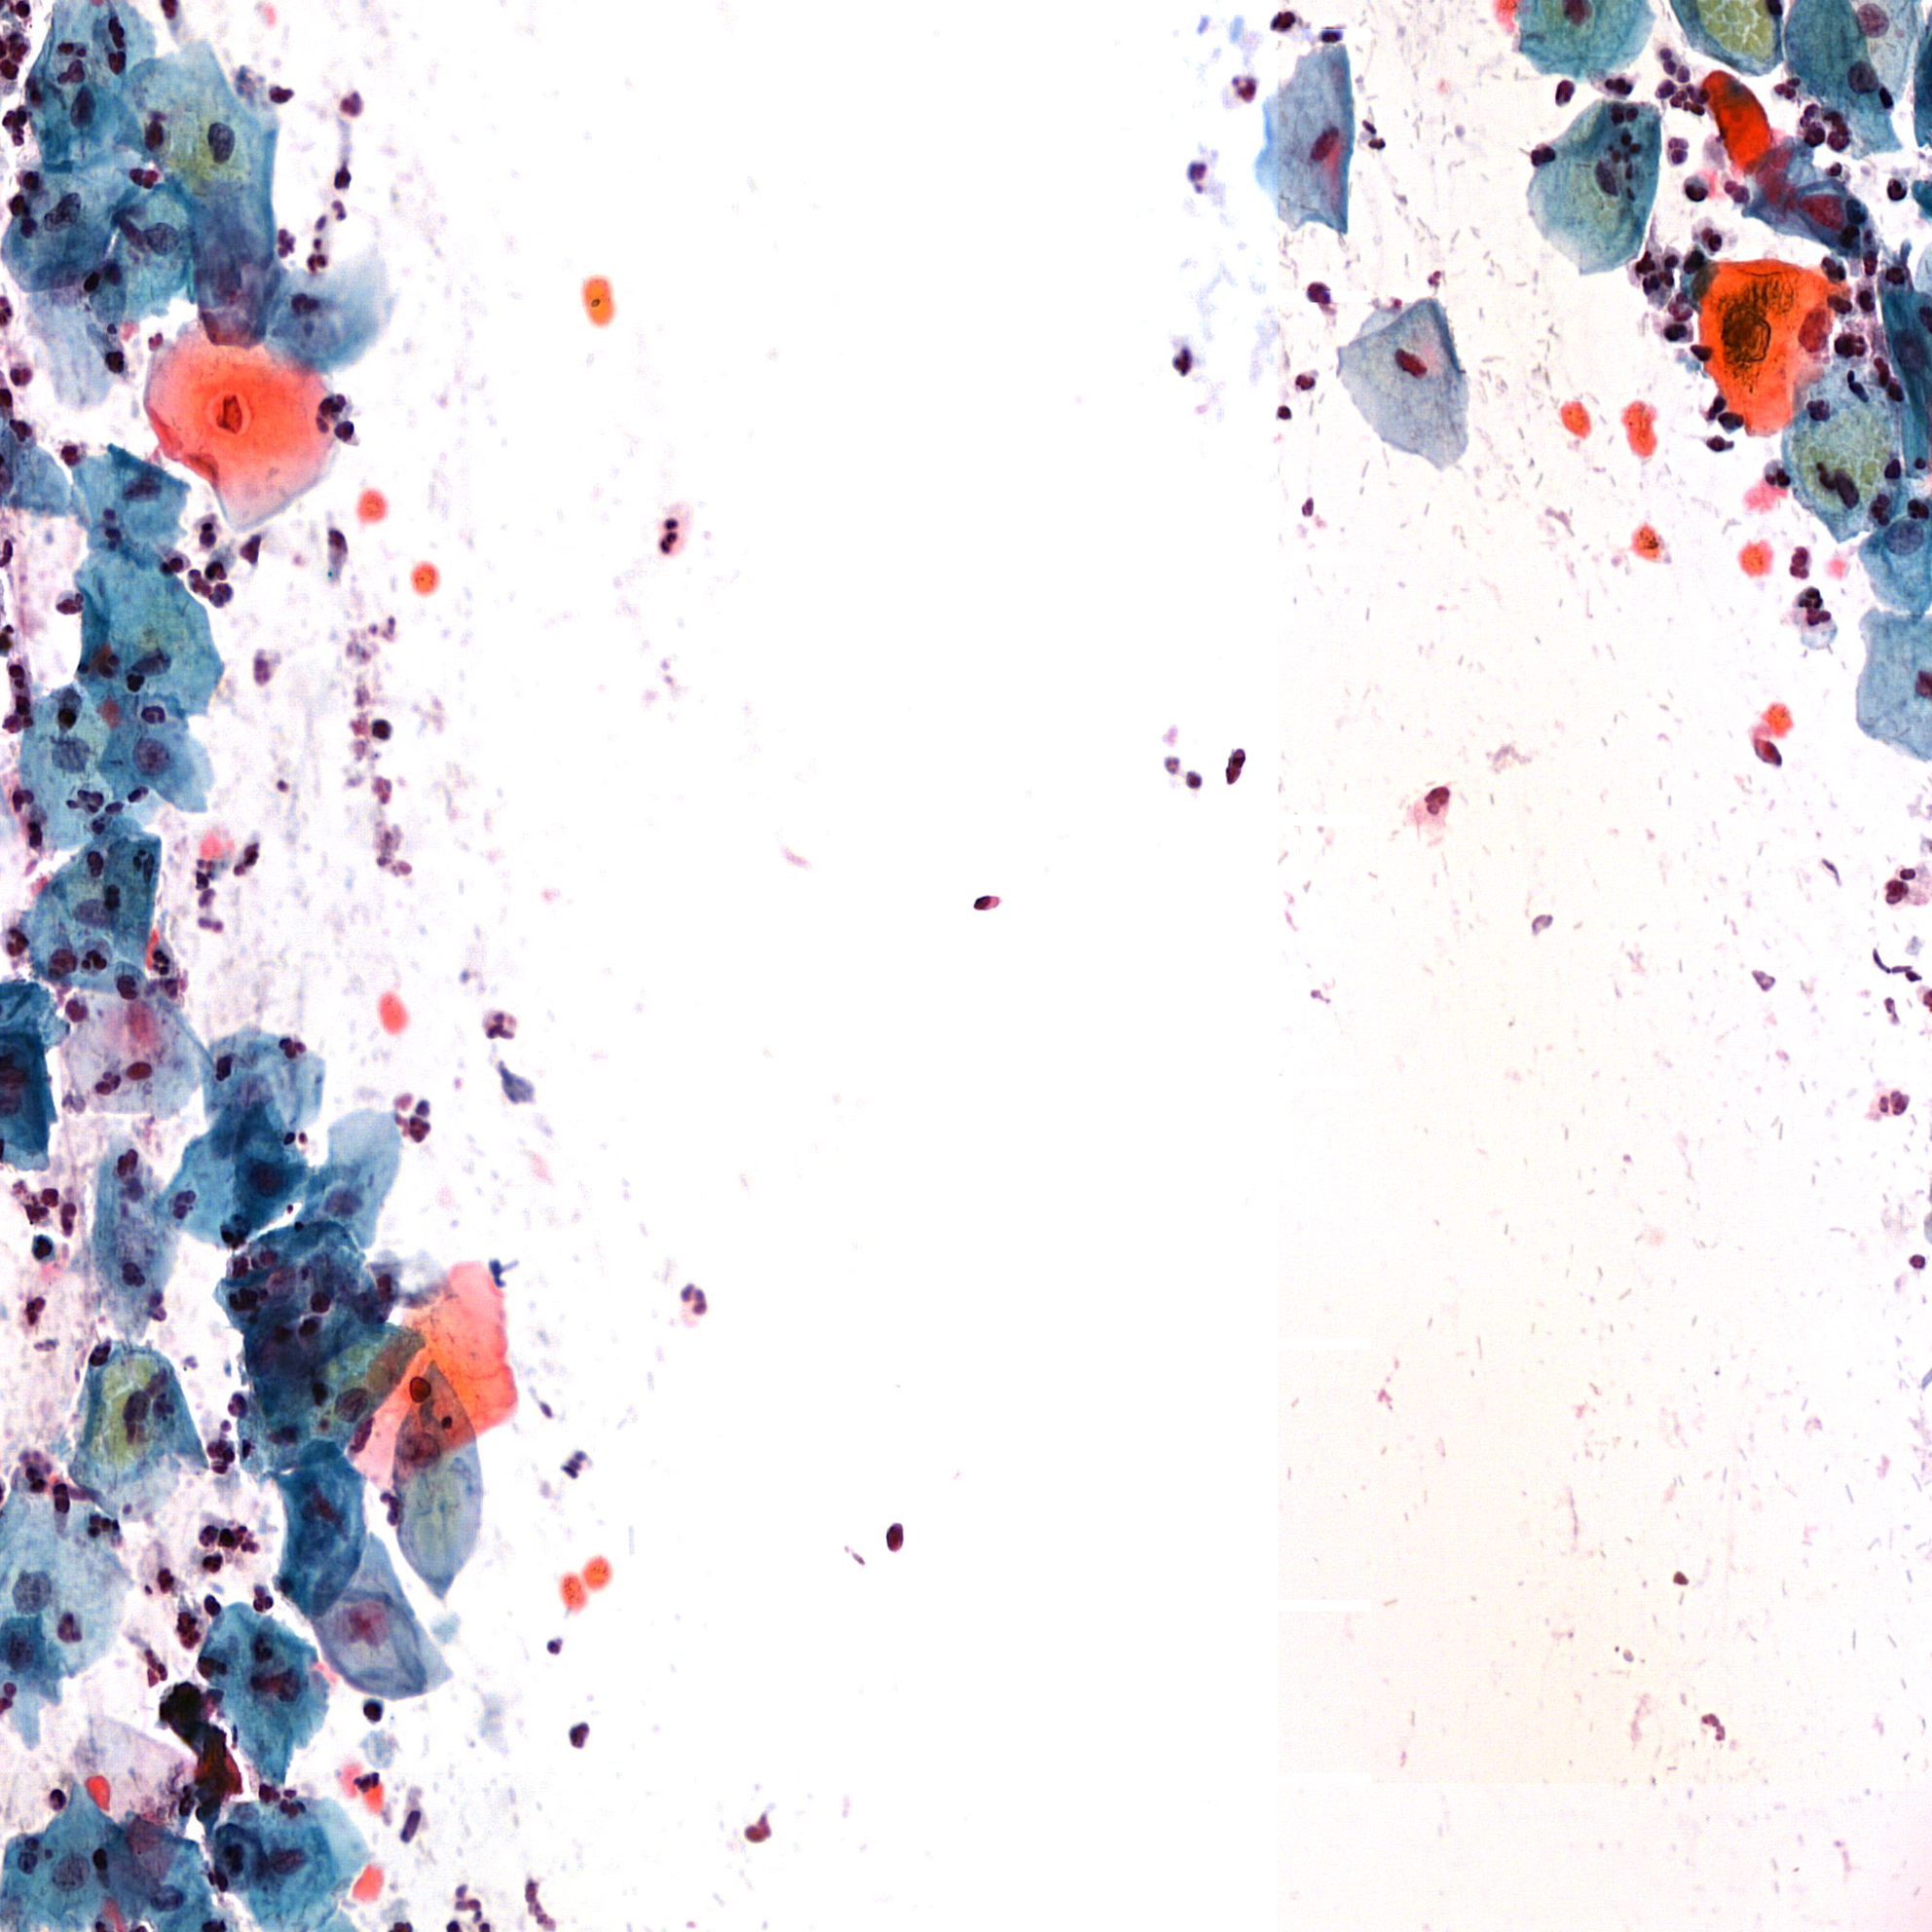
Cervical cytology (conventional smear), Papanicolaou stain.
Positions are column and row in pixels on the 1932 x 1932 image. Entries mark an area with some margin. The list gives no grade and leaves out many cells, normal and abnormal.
Normal cells (NILM) at column 1763, row 43
Normal cells (NILM) at column 1310, row 155
Normal cells (NILM) at column 1600, row 186
Normal cells (NILM) at column 1406, row 383
Normal cells (NILM) at column 433, row 1492
Abnormal epithelial cells at column 135, row 1870